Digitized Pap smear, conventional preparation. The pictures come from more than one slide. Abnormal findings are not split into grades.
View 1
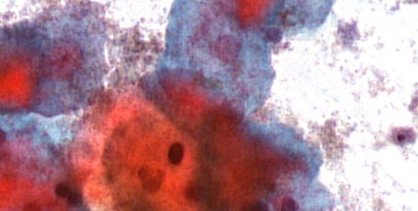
Seen here: normal, NILM.
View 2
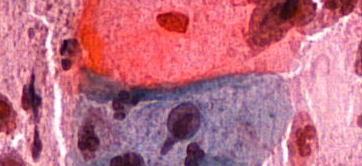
Normal, NILM.
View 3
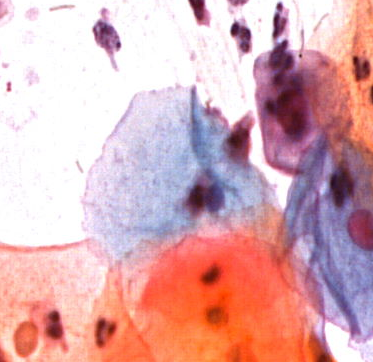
Interpretation: normal, NILM.
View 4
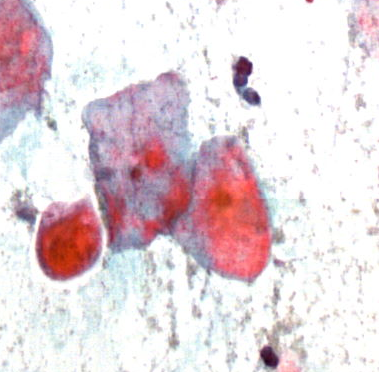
Not interpretable.